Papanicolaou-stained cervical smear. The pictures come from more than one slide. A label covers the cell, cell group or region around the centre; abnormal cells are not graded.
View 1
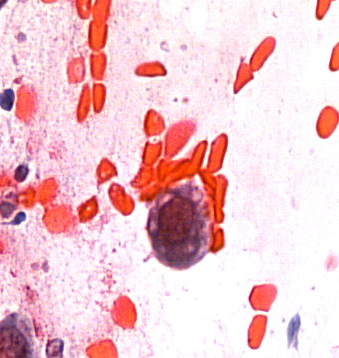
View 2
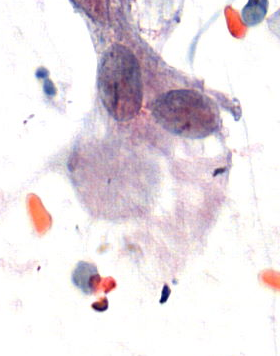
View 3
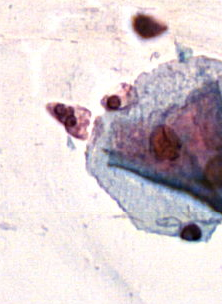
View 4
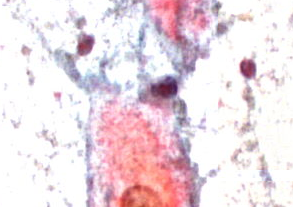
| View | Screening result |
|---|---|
| 1 | unsuitable for assessment |
| 2 | abnormal cells (epithelial cell abnormality) |
| 3 | normal cells (NILM) |
| 4 | unsuitable for assessment |